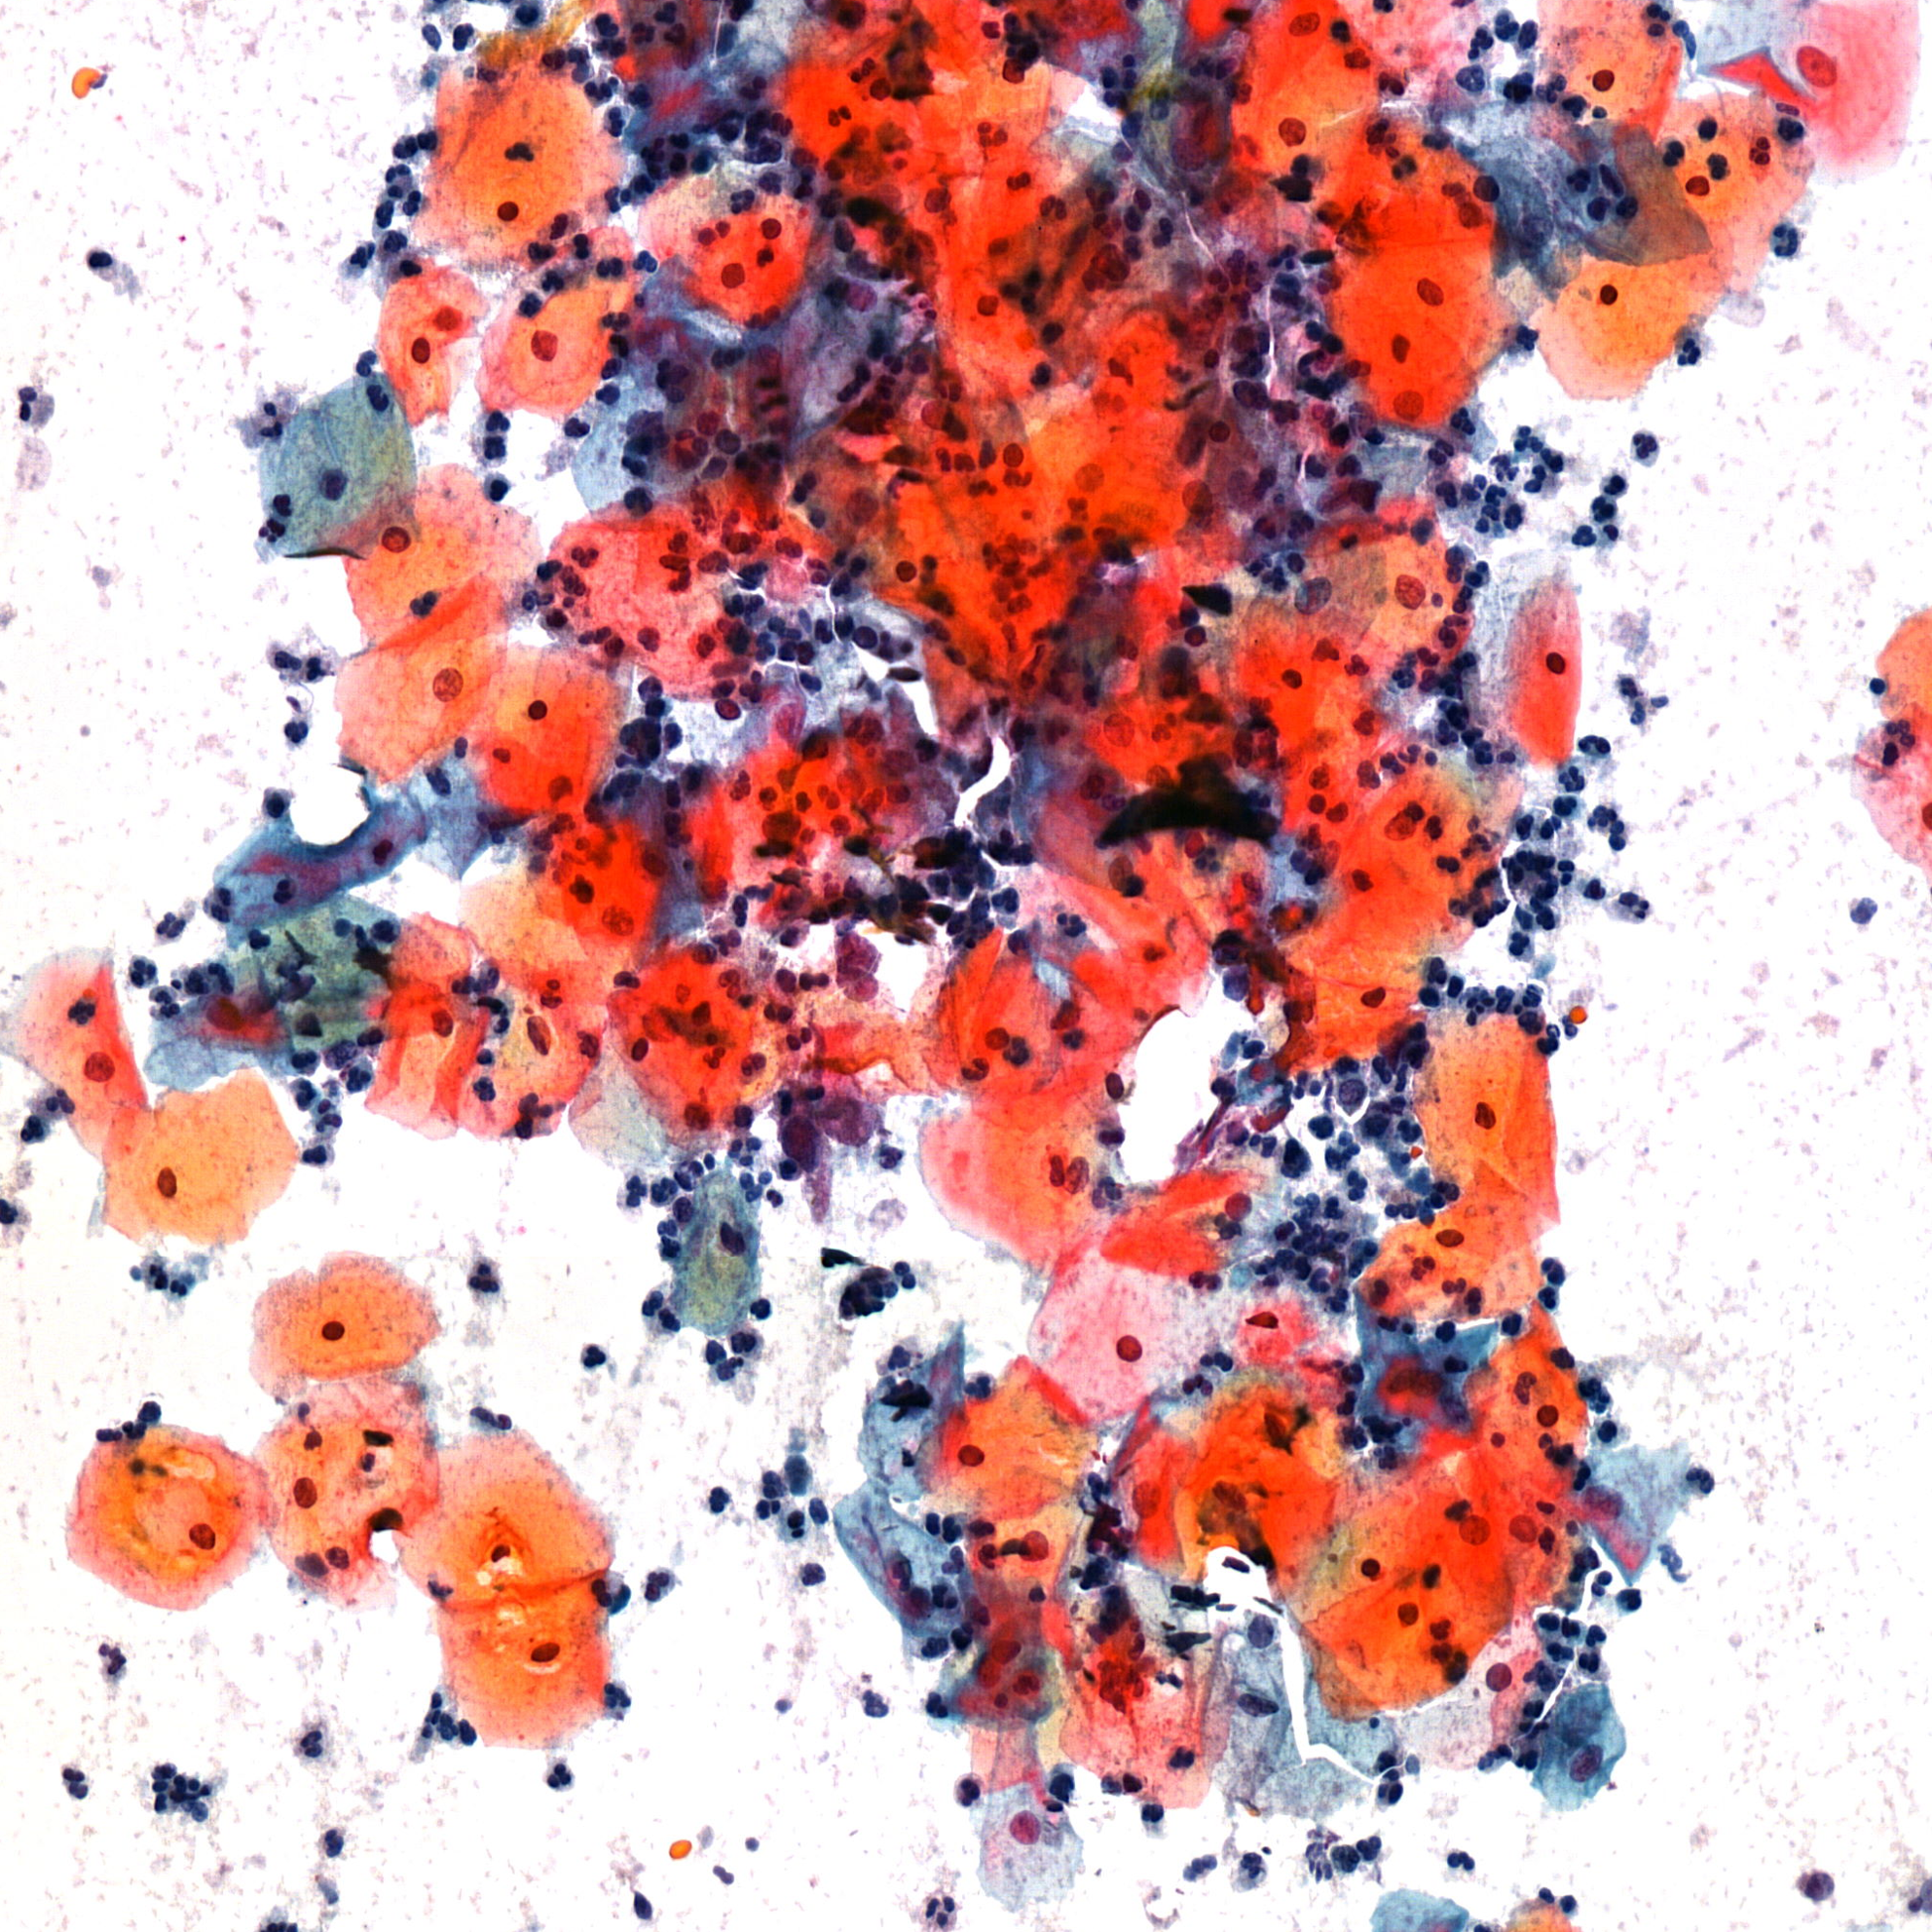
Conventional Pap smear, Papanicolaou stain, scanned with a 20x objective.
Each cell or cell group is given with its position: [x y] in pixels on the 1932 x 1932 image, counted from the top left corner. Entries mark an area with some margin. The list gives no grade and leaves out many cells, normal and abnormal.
- [1605 191]: normal cells (NILM)
- [338 467]: normal cells (NILM)
- [284 950]: normal cells (NILM)
- [713 1261]: normal cells (NILM)
- [931 1461]: normal cells (NILM)
- [1630 1510]: normal cells (NILM)
- [1419 1920]: not interpretable